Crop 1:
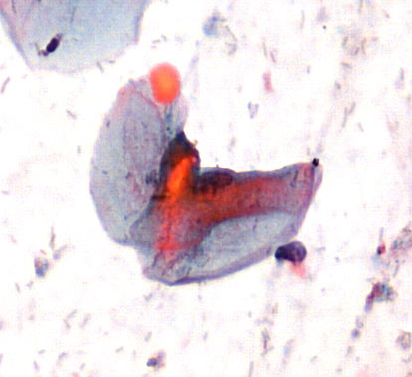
Papanicolaou-stained cervical smear.
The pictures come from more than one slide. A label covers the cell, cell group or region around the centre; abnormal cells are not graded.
Not interpretable.
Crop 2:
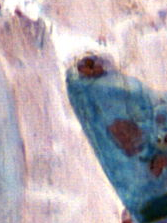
Classified as no epithelial abnormality (NILM).